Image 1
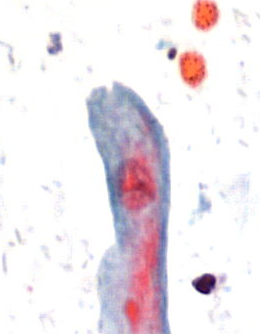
Digitized Pap smear, conventional preparation.
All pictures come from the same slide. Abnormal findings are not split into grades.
Screening result: epithelial cell abnormality
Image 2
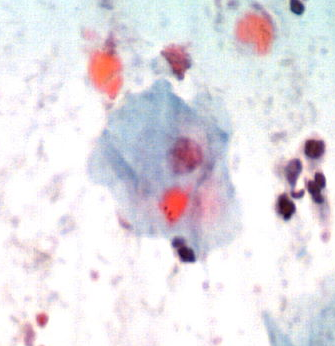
Screening result: negative for intraepithelial lesion or malignancy (NILM)
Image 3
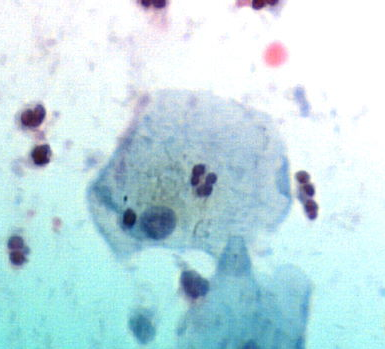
Screening result: negative for intraepithelial lesion or malignancy (NILM)
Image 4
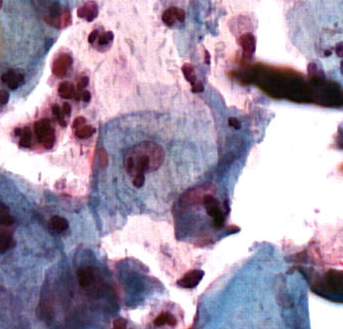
Screening result: negative for intraepithelial lesion or malignancy (NILM)
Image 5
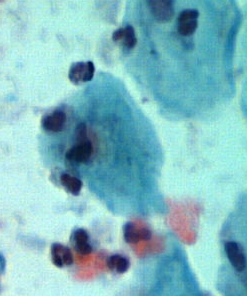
Screening result: negative for intraepithelial lesion or malignancy (NILM)